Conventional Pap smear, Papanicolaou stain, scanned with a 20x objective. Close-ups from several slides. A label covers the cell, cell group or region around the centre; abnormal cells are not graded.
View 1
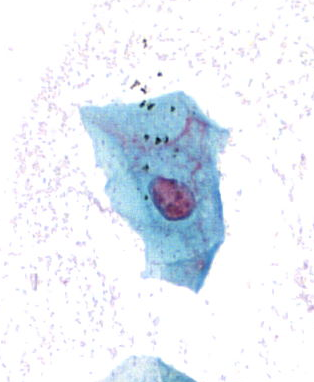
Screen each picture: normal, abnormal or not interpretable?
Seen here: epithelial cell abnormality.
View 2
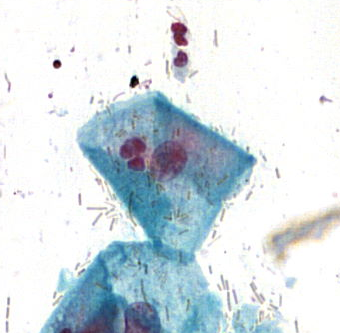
Classified as normal, NILM.
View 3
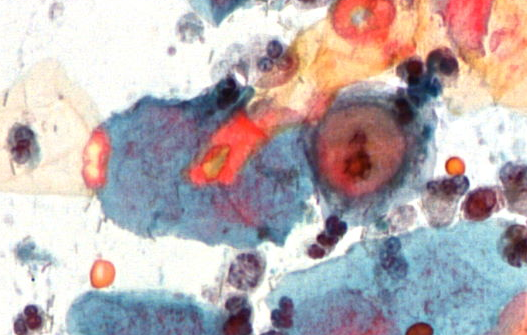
Normal, NILM.
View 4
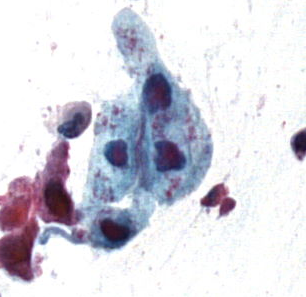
Epithelial cell abnormality.
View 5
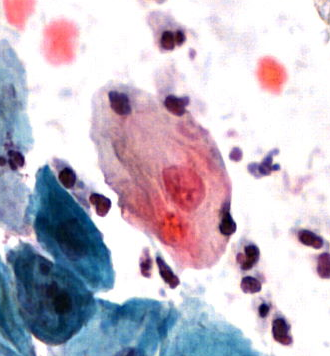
Seen here: epithelial cell abnormality.
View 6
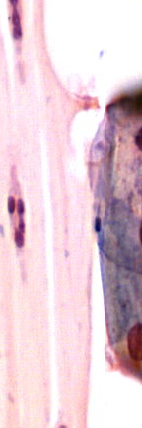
Seen here: unsuitable for assessment.